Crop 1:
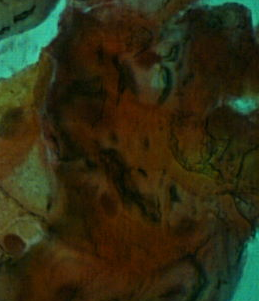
Cervical cytology (conventional smear), Papanicolaou stain.
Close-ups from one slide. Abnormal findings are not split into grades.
Read as not suitable for evaluation.
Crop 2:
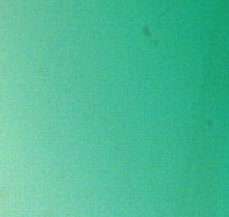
Read as not suitable for evaluation.